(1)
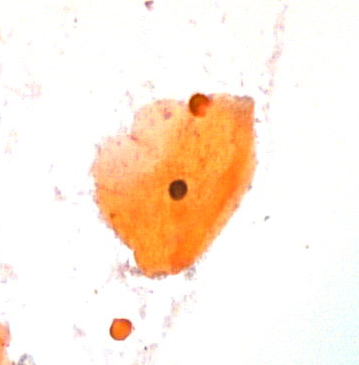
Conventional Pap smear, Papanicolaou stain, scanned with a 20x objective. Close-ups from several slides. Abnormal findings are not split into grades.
Read as normal cells (NILM).
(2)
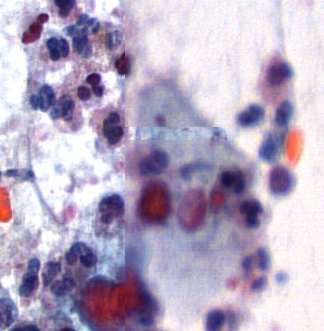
Read as not interpretable.
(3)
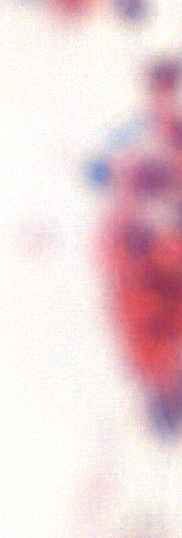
Classified as not interpretable.
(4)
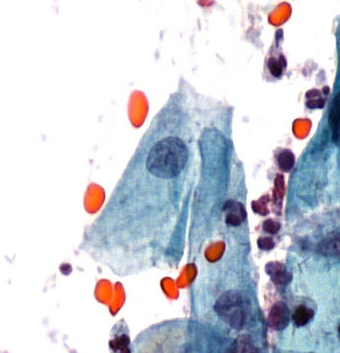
Read as epithelial cell abnormality.
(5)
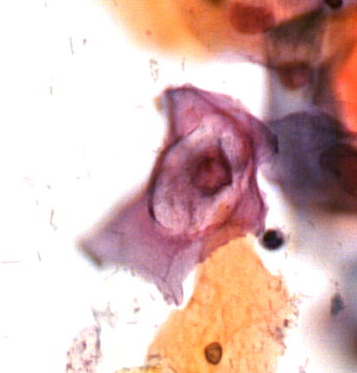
Classified as normal cells (NILM).
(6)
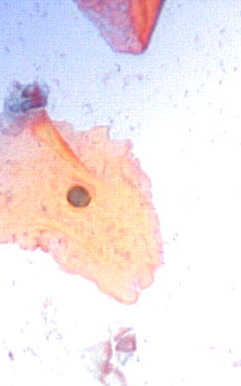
Seen here: normal cells (NILM).
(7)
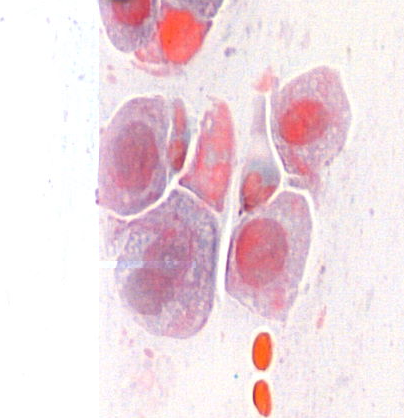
Read as epithelial cell abnormality.
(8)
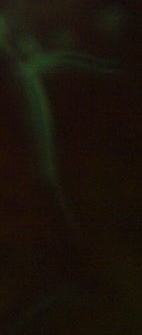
Interpretation: not interpretable.